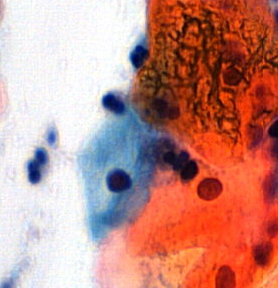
Papanicolaou-stained cervical smear.
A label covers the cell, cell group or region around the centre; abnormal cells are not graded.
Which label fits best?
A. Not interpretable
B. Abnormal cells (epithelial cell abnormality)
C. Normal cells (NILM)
A. Not interpretable